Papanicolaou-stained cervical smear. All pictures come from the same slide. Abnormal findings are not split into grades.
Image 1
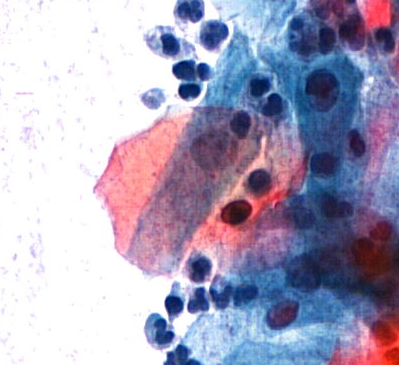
Seen here: no epithelial abnormality (NILM).
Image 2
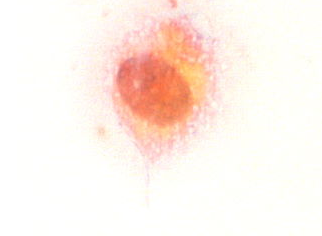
Interpretation: epithelial cell abnormality.
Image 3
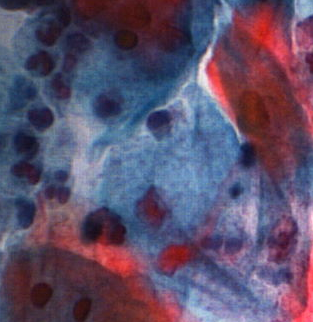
Seen here: no epithelial abnormality (NILM).
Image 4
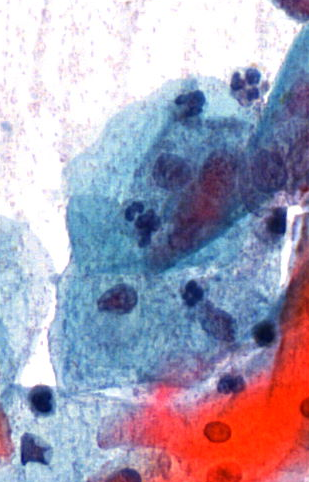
Read as no epithelial abnormality (NILM).